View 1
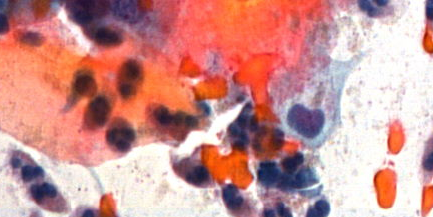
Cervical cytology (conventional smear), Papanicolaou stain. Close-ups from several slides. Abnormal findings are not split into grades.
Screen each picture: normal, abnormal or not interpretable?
Seen here: abnormal cells (epithelial cell abnormality).
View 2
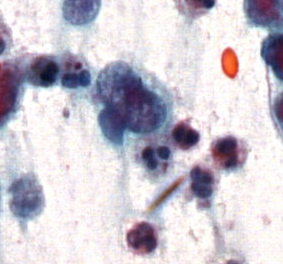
Seen here: abnormal cells (epithelial cell abnormality).
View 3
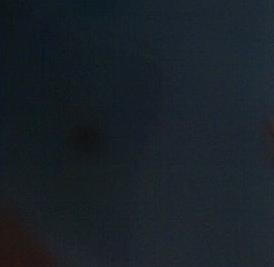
Interpretation: unsuitable for assessment.
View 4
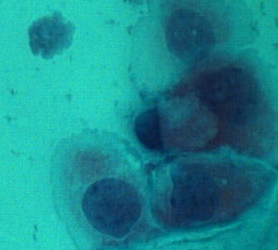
Classified as abnormal cells (epithelial cell abnormality).
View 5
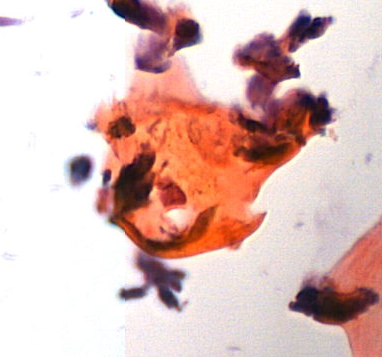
Read as negative for intraepithelial lesion or malignancy (NILM).